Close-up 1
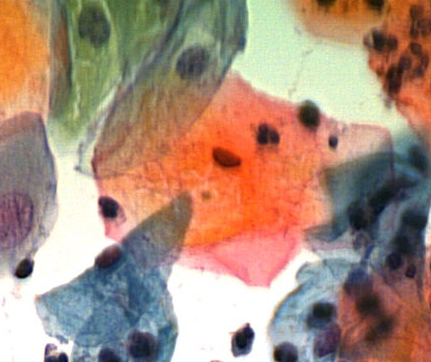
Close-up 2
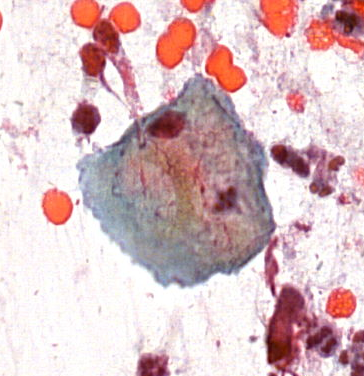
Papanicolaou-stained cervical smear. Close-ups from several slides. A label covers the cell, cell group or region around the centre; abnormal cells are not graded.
Close-up 1: negative for intraepithelial lesion or malignancy (NILM)
Close-up 2: negative for intraepithelial lesion or malignancy (NILM)